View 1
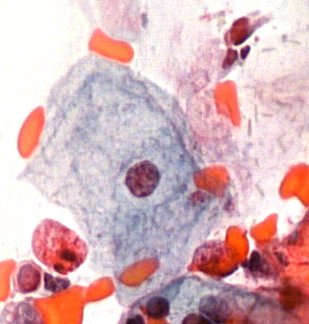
Cervical cytology (conventional smear), Papanicolaou stain.
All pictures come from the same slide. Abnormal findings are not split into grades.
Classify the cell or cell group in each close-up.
Seen here: normal, NILM.
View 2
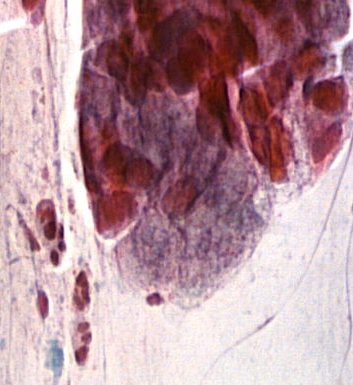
Seen here: abnormal epithelial cells.
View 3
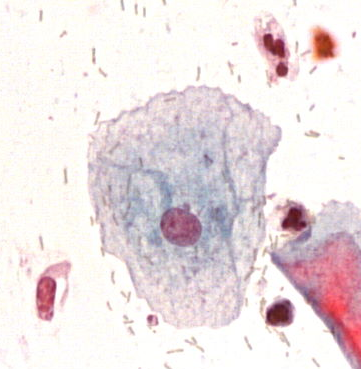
Classified as normal, NILM.
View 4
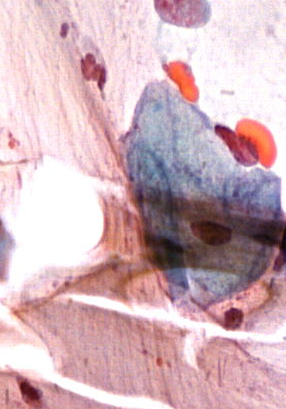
Seen here: unsuitable for assessment.
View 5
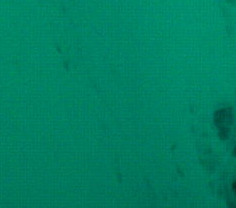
Read as unsuitable for assessment.
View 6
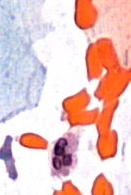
Interpretation: unsuitable for assessment.